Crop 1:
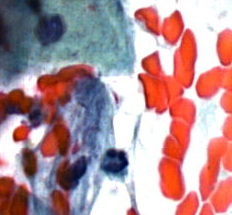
Digitized Pap smear, conventional preparation.
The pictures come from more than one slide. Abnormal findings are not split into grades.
Interpretation: no epithelial abnormality (NILM).
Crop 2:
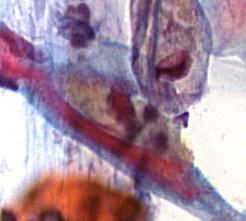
Interpretation: no epithelial abnormality (NILM).